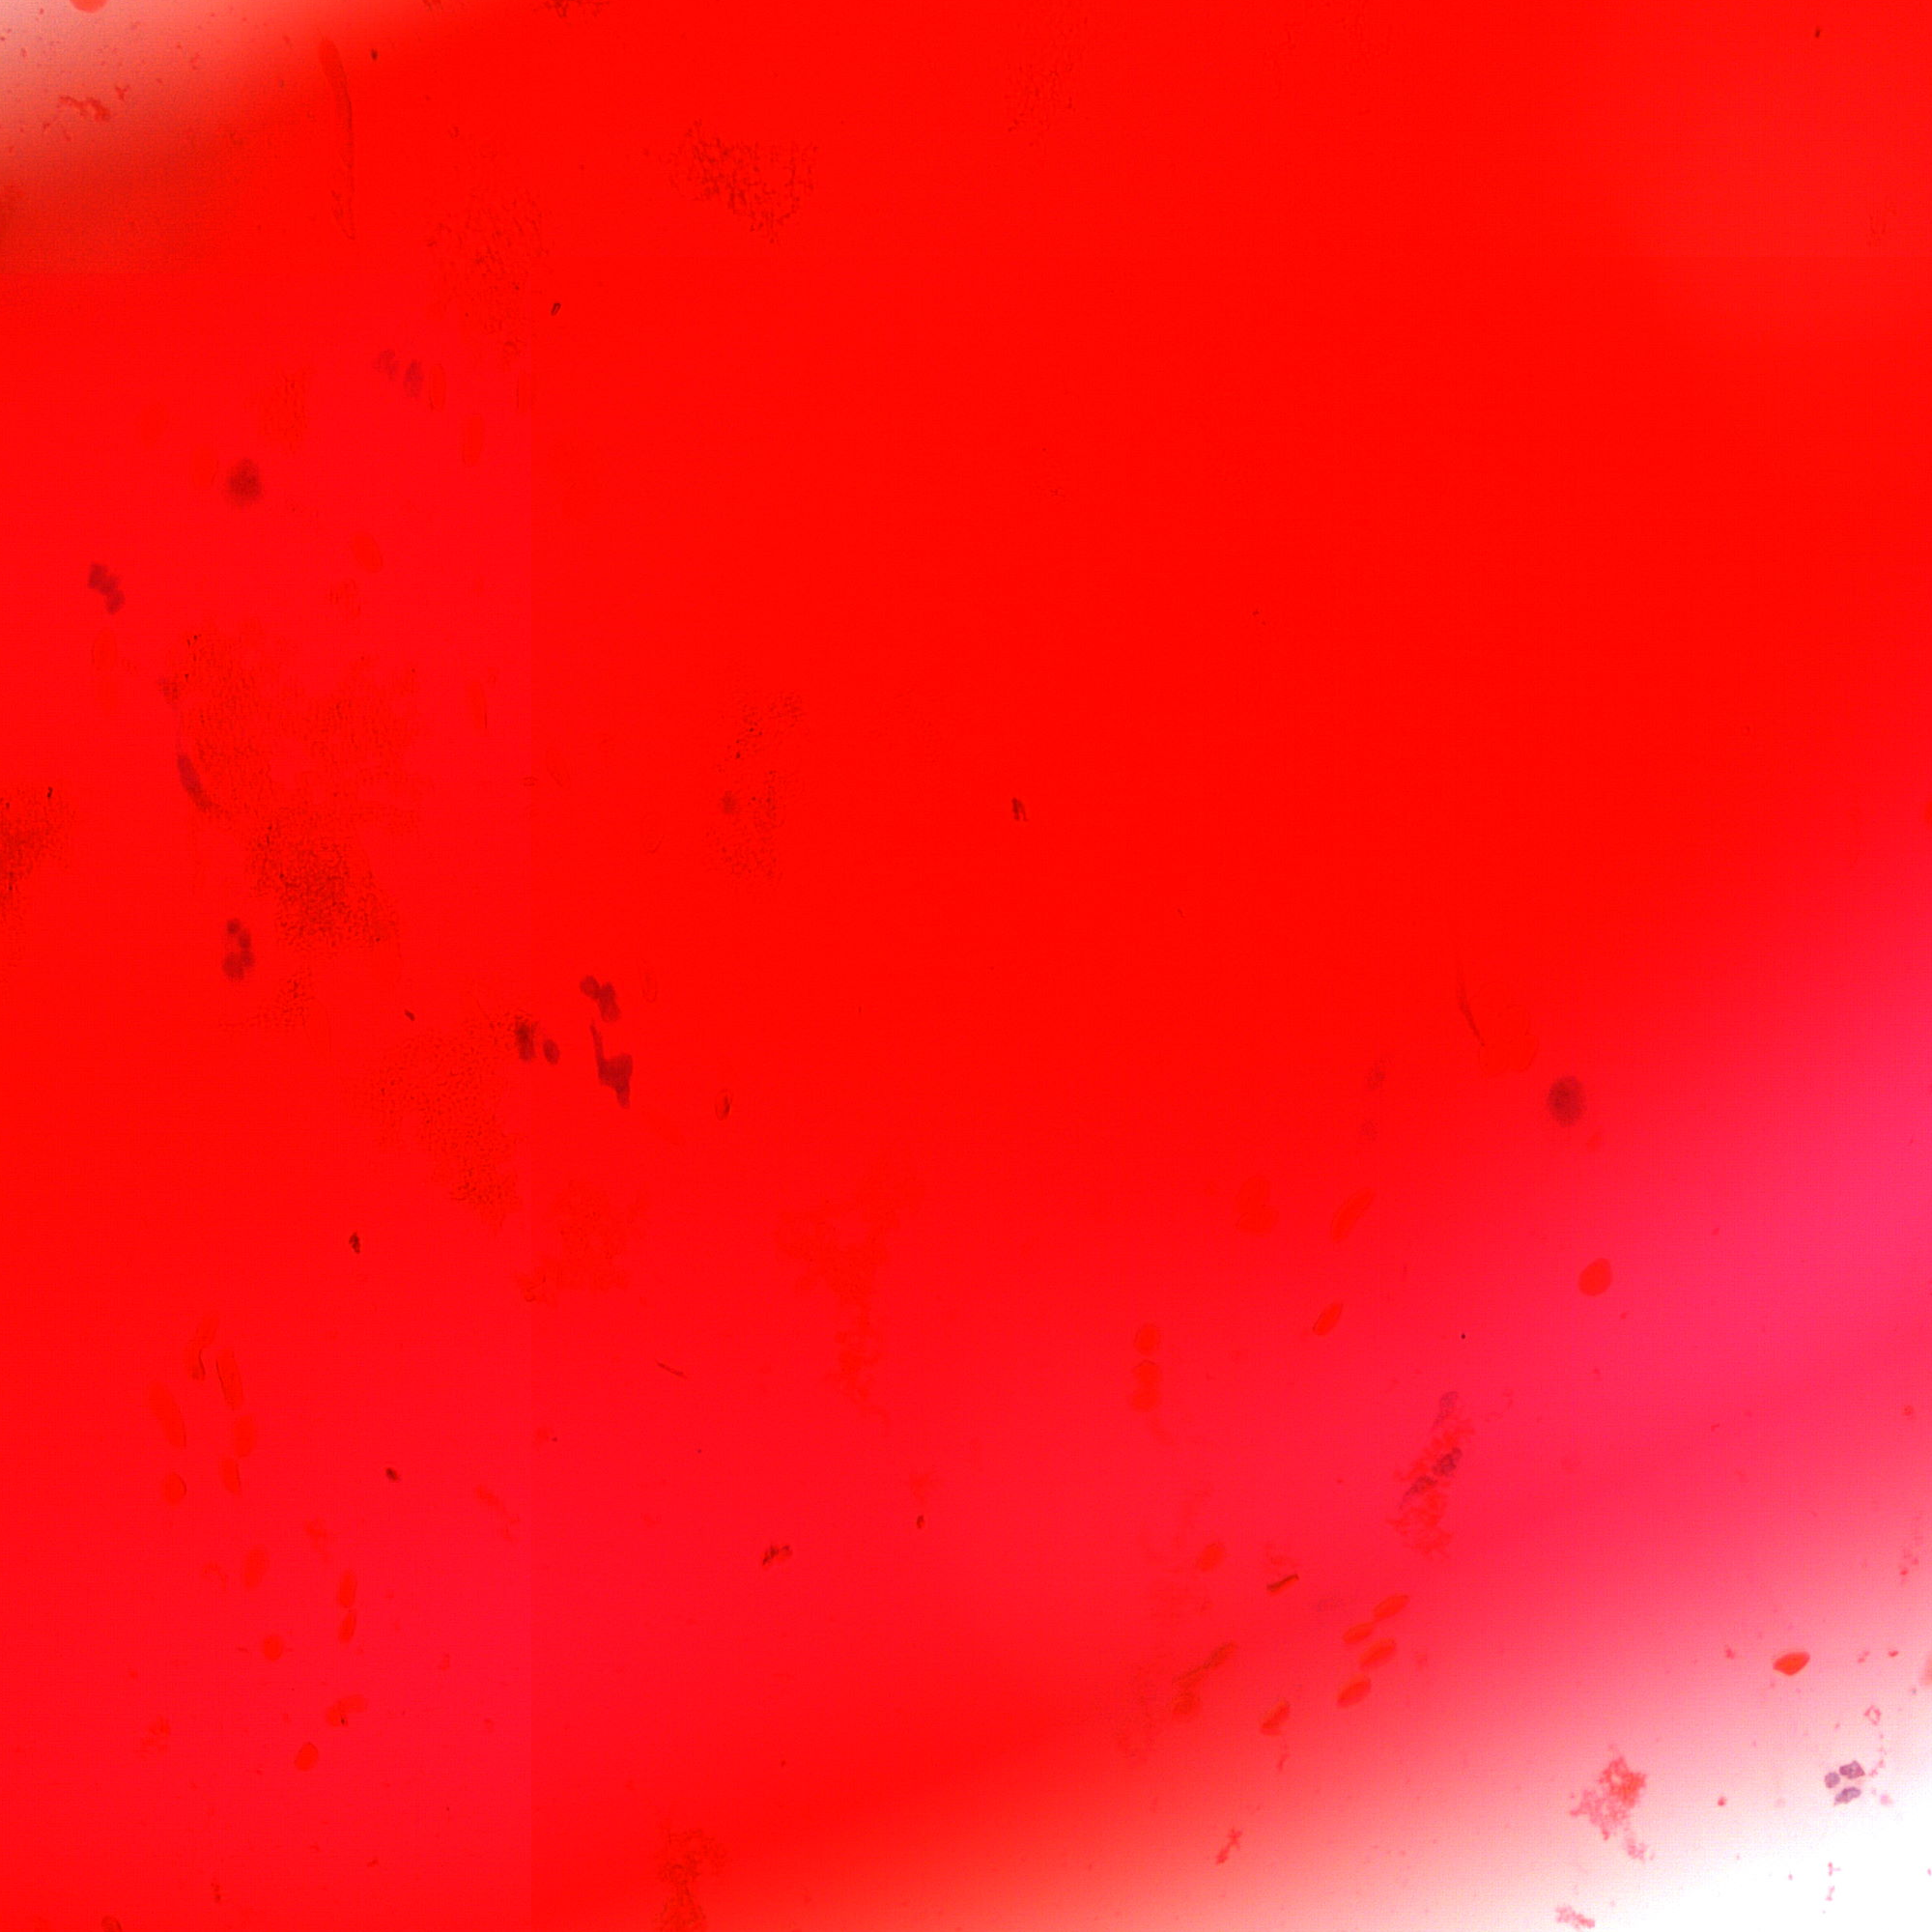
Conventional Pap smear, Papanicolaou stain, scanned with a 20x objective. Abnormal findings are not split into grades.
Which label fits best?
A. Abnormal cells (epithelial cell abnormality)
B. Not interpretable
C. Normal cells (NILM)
B. Not interpretable